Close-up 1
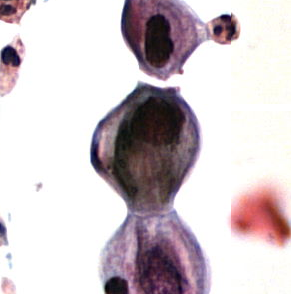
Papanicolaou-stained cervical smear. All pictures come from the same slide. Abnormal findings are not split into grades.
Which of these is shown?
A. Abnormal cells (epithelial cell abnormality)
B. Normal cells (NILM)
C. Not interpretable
A. Abnormal cells (epithelial cell abnormality)
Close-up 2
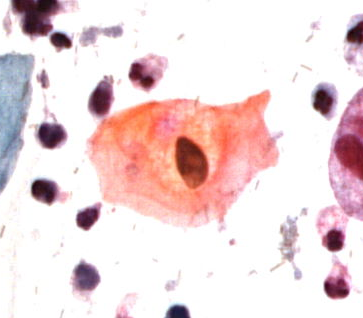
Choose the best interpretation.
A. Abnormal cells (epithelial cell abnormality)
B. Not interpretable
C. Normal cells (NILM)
A. Abnormal cells (epithelial cell abnormality)